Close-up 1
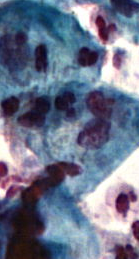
Cervical cytology (conventional smear), Papanicolaou stain.
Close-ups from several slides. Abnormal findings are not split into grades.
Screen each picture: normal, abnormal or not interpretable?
Read as negative for intraepithelial lesion or malignancy (NILM).
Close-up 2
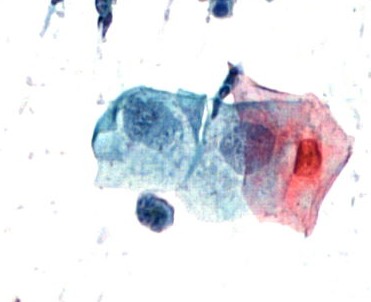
Interpretation: abnormal cells (epithelial cell abnormality).
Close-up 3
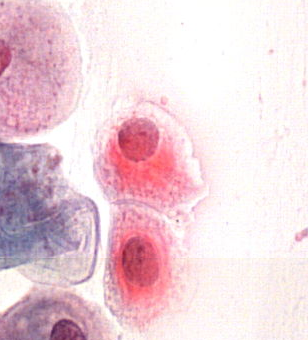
Abnormal cells (epithelial cell abnormality).
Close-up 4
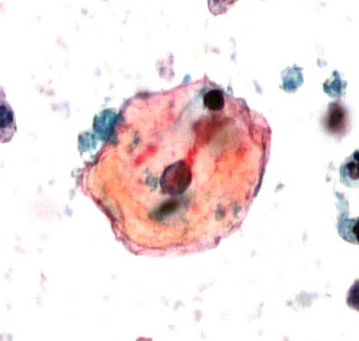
Read as negative for intraepithelial lesion or malignancy (NILM).